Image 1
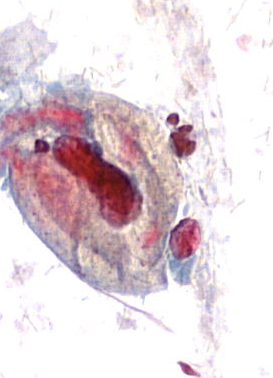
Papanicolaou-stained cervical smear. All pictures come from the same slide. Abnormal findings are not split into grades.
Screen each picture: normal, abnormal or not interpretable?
Classified as epithelial cell abnormality.
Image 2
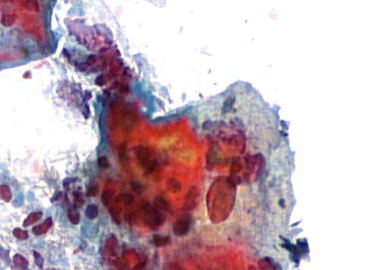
Read as normal, NILM.
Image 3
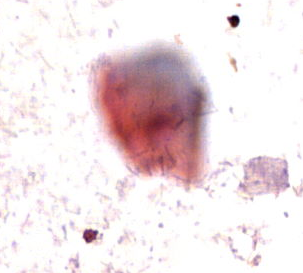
Interpretation: unsuitable for assessment.
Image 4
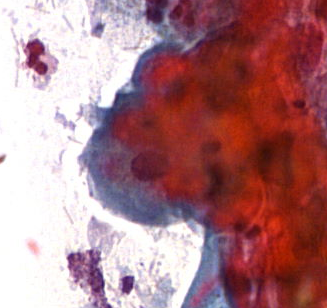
Classified as normal, NILM.
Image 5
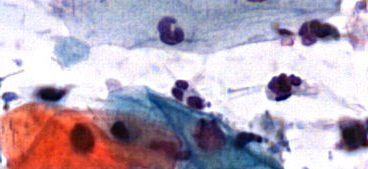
Interpretation: unsuitable for assessment.
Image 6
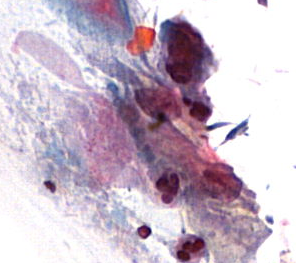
Seen here: normal, NILM.
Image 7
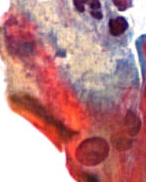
Normal, NILM.
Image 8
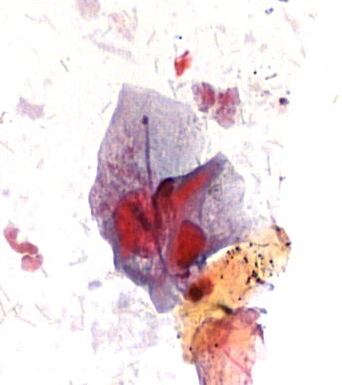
Classified as epithelial cell abnormality.